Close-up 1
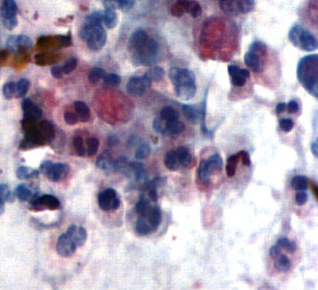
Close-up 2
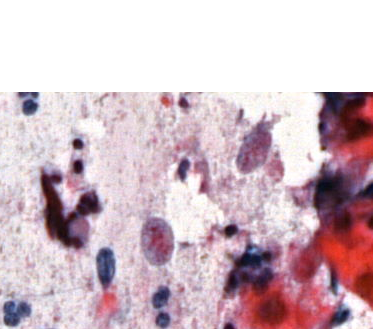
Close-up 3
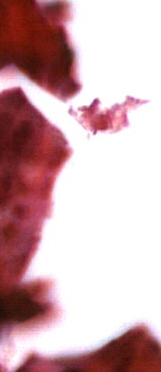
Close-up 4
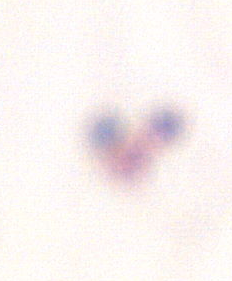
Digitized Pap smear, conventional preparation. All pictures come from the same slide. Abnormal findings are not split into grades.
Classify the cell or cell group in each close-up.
Close-up 1: not suitable for evaluation
Close-up 2: not suitable for evaluation
Close-up 3: not suitable for evaluation
Close-up 4: not suitable for evaluation